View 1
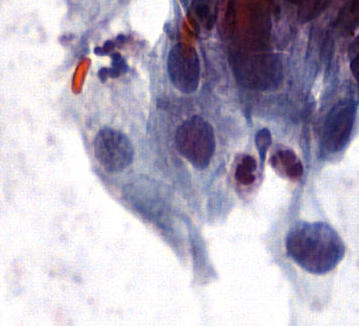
Cervical cytology (conventional smear), Papanicolaou stain.
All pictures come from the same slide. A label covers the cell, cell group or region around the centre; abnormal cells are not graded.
Screening result: epithelial cell abnormality
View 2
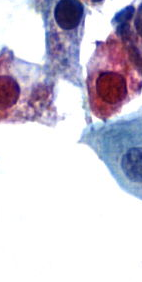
Screening result: epithelial cell abnormality
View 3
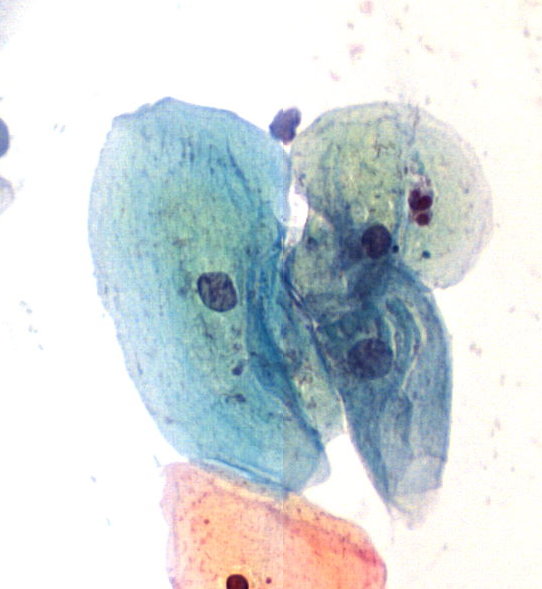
Screening result: no epithelial abnormality (NILM)
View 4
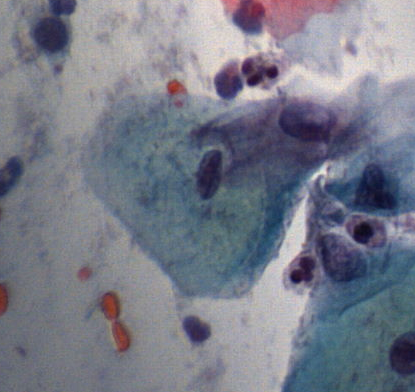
Screening result: epithelial cell abnormality
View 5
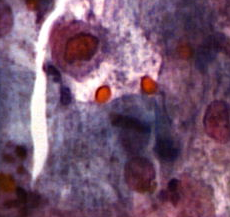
Screening result: no epithelial abnormality (NILM)
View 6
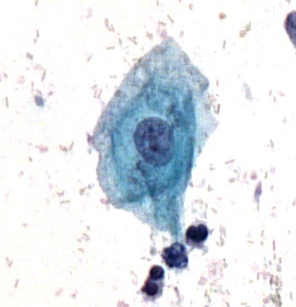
Screening result: epithelial cell abnormality